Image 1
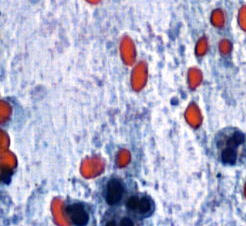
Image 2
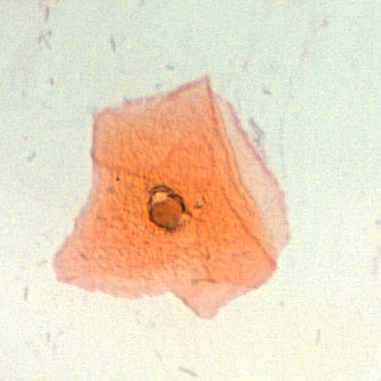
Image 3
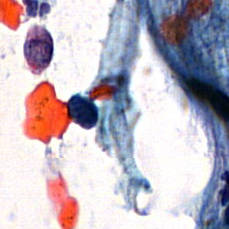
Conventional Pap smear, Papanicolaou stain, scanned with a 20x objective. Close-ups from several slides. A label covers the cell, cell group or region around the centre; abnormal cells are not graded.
{"image_1": "not interpretable", "image_2": "normal cells (NILM)", "image_3": "not interpretable"}